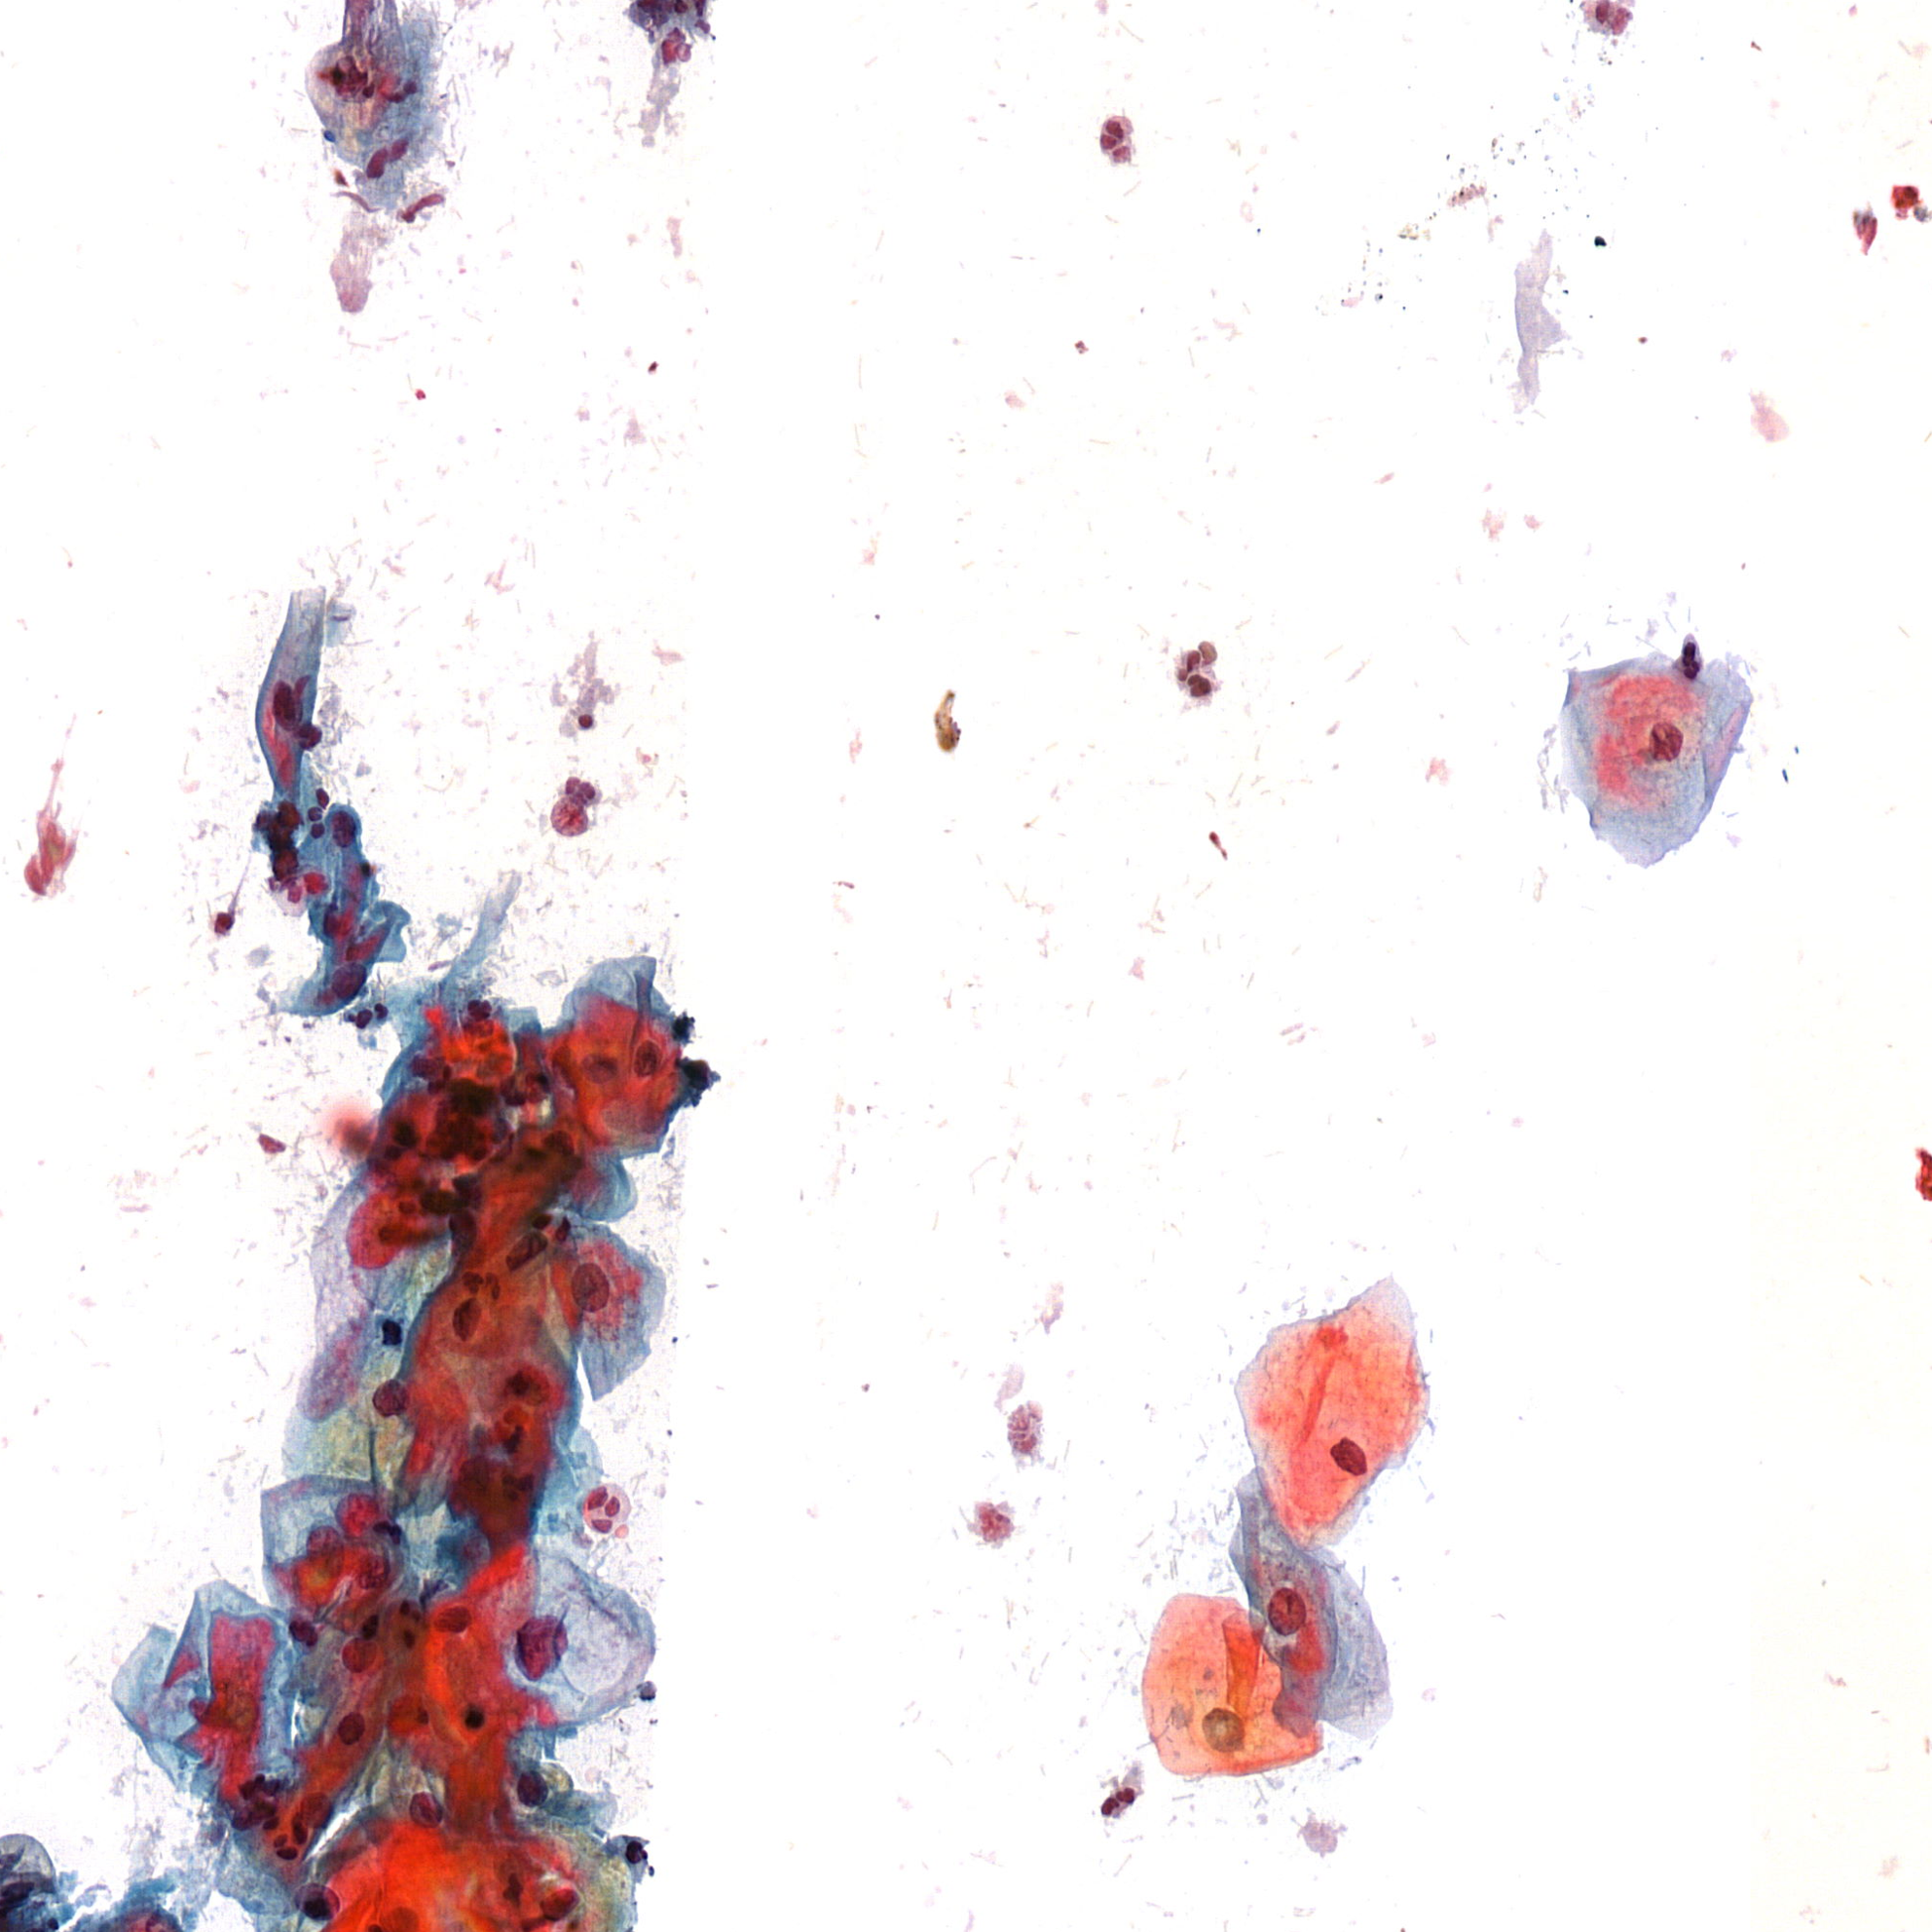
Digitized Pap smear, conventional preparation.
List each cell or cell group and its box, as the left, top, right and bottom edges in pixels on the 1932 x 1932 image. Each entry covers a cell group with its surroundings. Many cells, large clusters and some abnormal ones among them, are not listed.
Normal, NILM at left=223, top=0, right=531, bottom=278
Abnormal epithelial cells at left=396, top=1468, right=747, bottom=1832